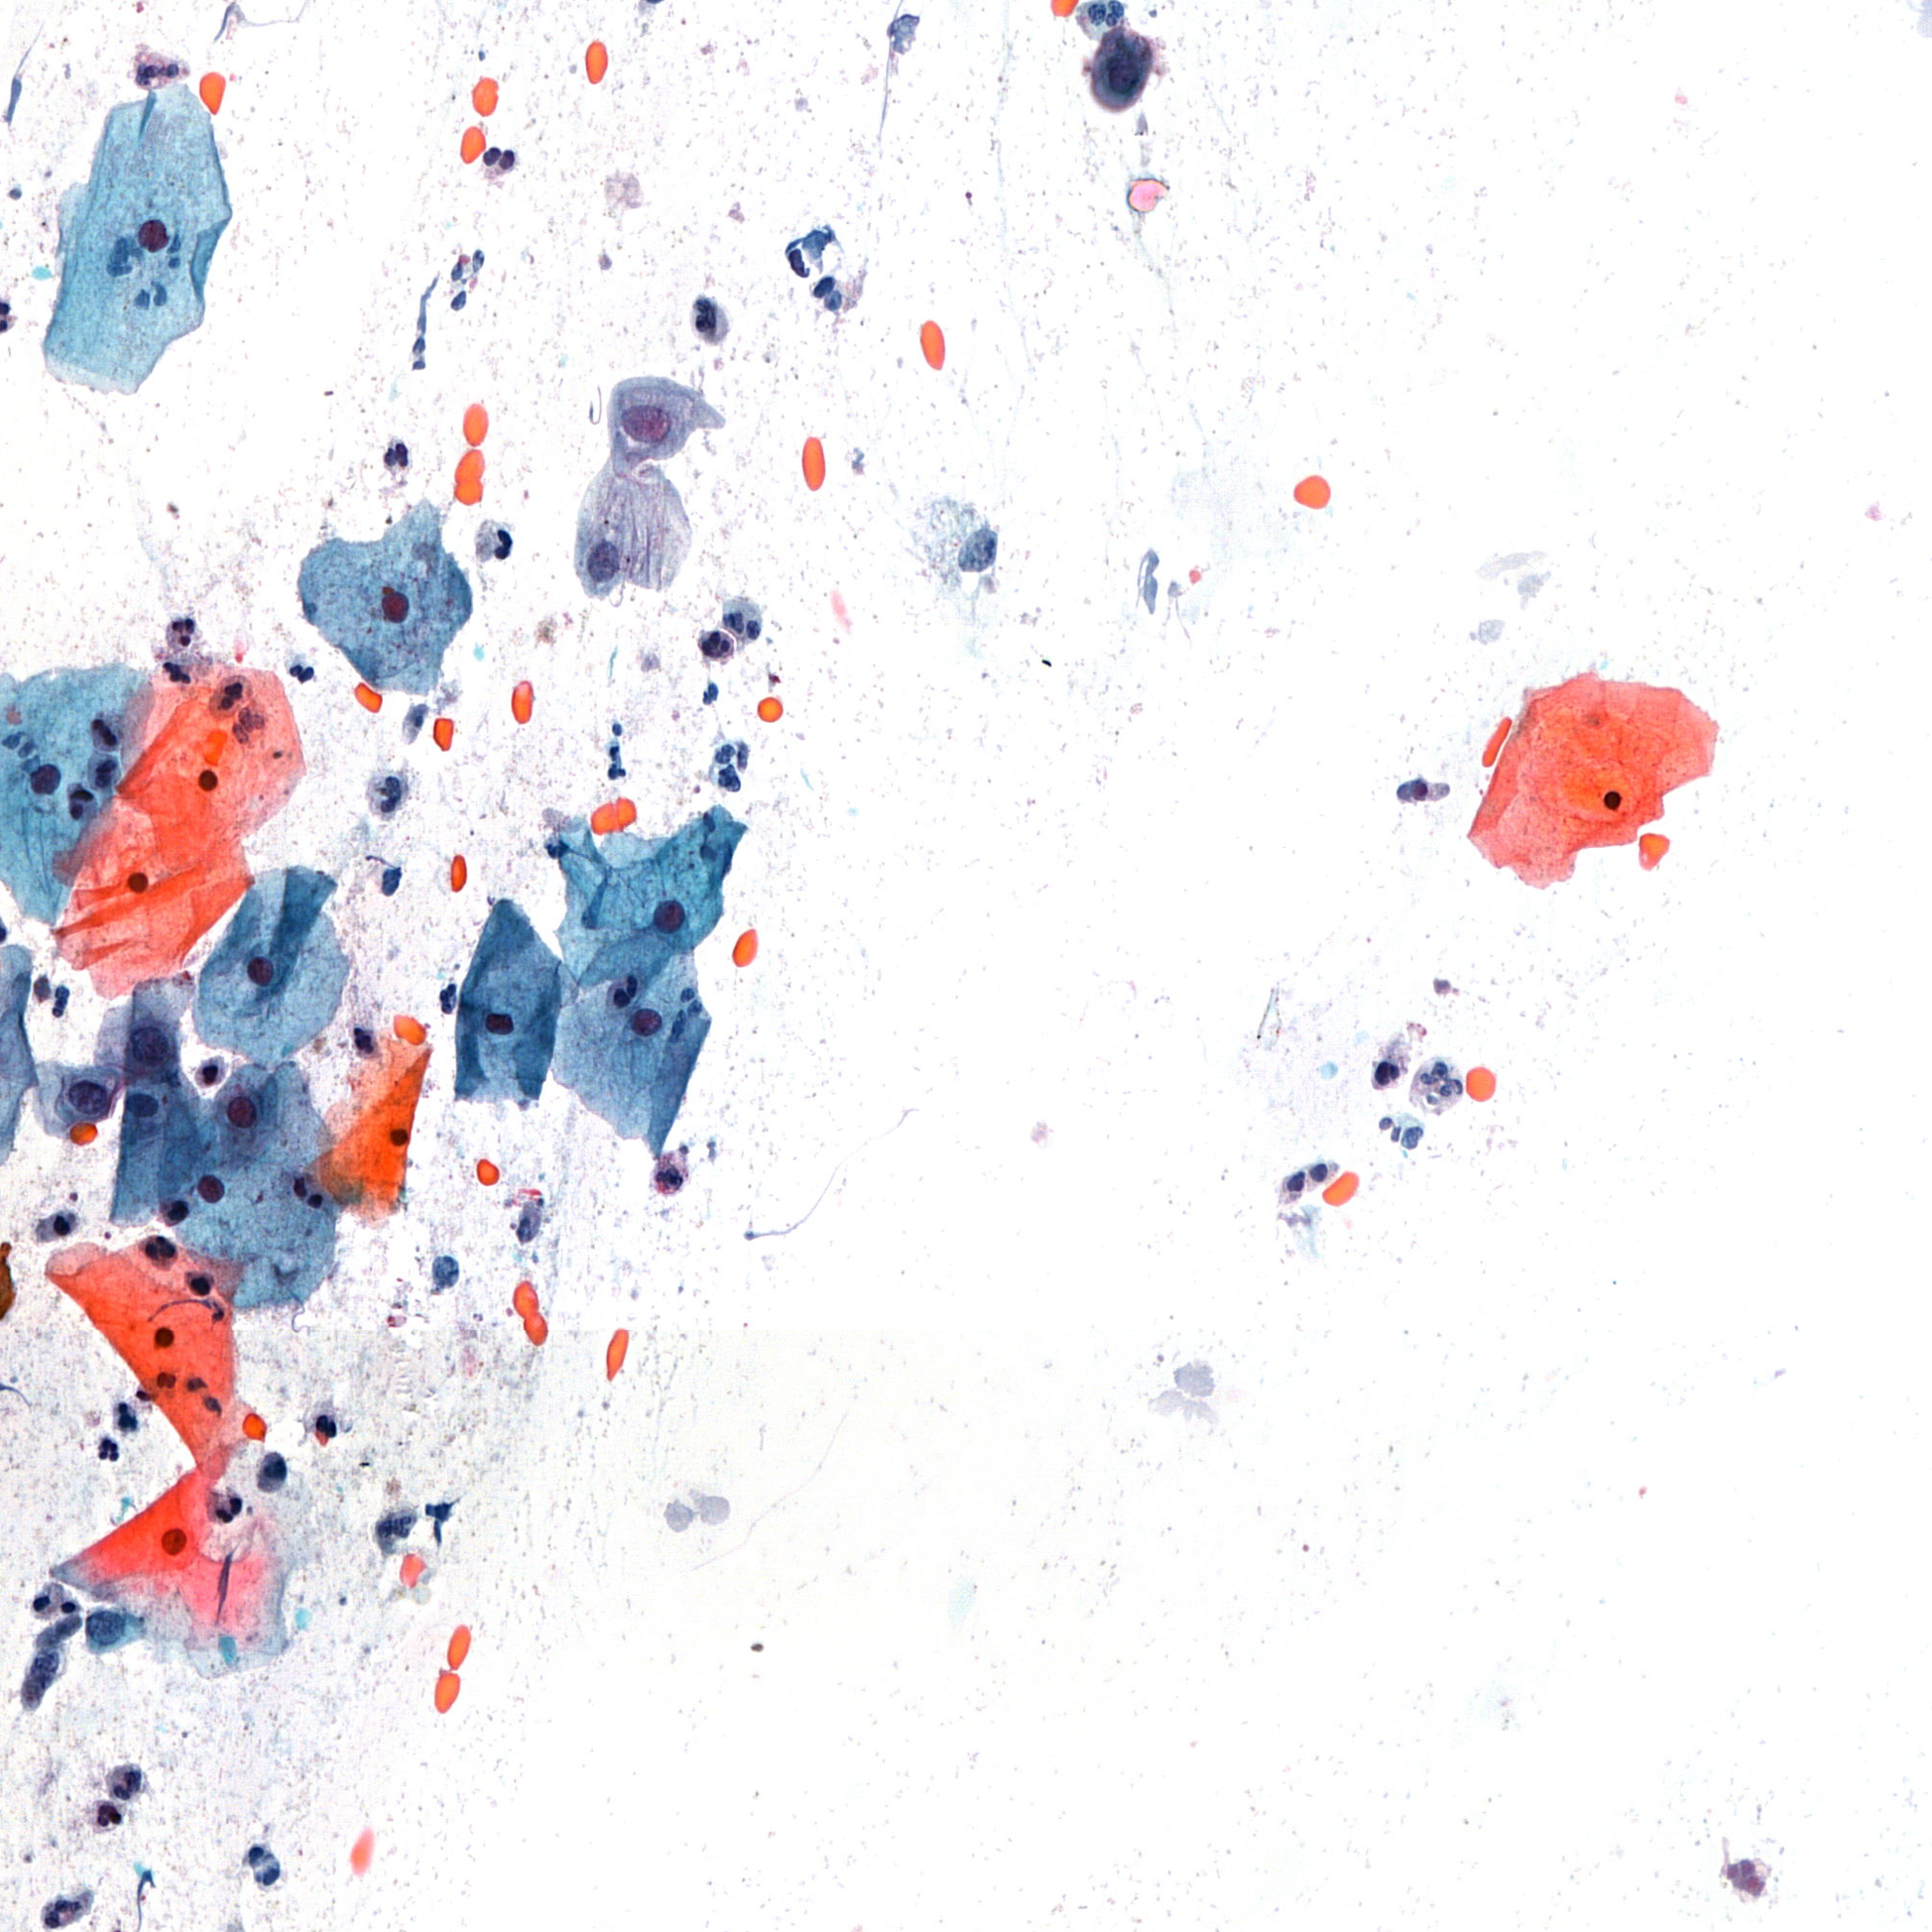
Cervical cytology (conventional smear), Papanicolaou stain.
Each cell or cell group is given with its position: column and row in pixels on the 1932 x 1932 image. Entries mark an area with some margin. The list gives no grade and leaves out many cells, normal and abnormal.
1. Negative for intraepithelial lesion or malignancy (NILM): column 159, row 239
2. Negative for intraepithelial lesion or malignancy (NILM): column 383, row 605
3. Negative for intraepithelial lesion or malignancy (NILM): column 93, row 789